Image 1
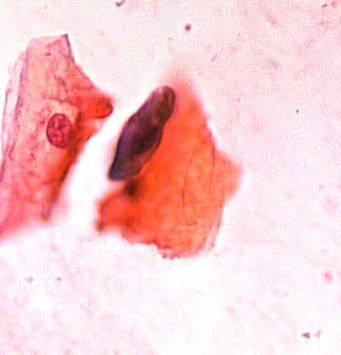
Conventional Pap smear, Papanicolaou stain, scanned with a 20x objective.
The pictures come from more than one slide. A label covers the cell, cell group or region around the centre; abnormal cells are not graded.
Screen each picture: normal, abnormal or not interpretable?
Seen here: not interpretable.
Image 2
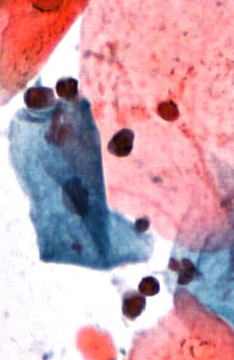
Seen here: no epithelial abnormality (NILM).
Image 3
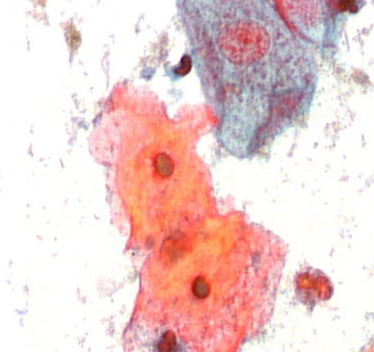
Seen here: no epithelial abnormality (NILM).
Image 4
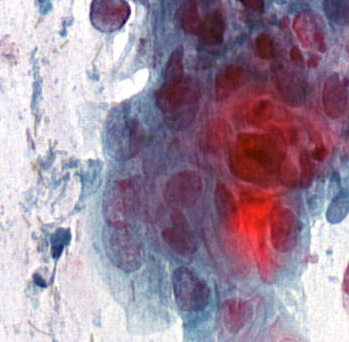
Seen here: abnormal epithelial cells.
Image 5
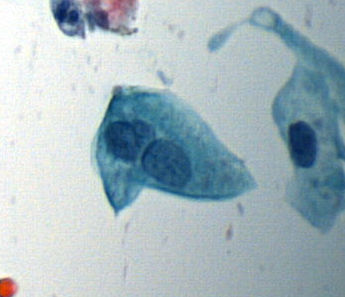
Classified as abnormal epithelial cells.
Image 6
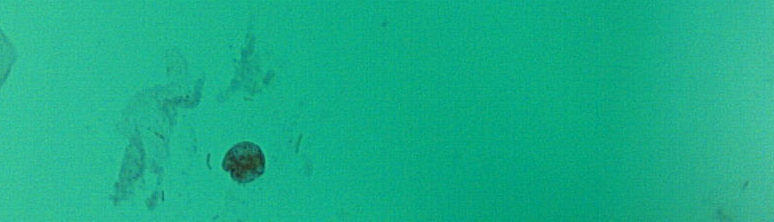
Seen here: not interpretable.